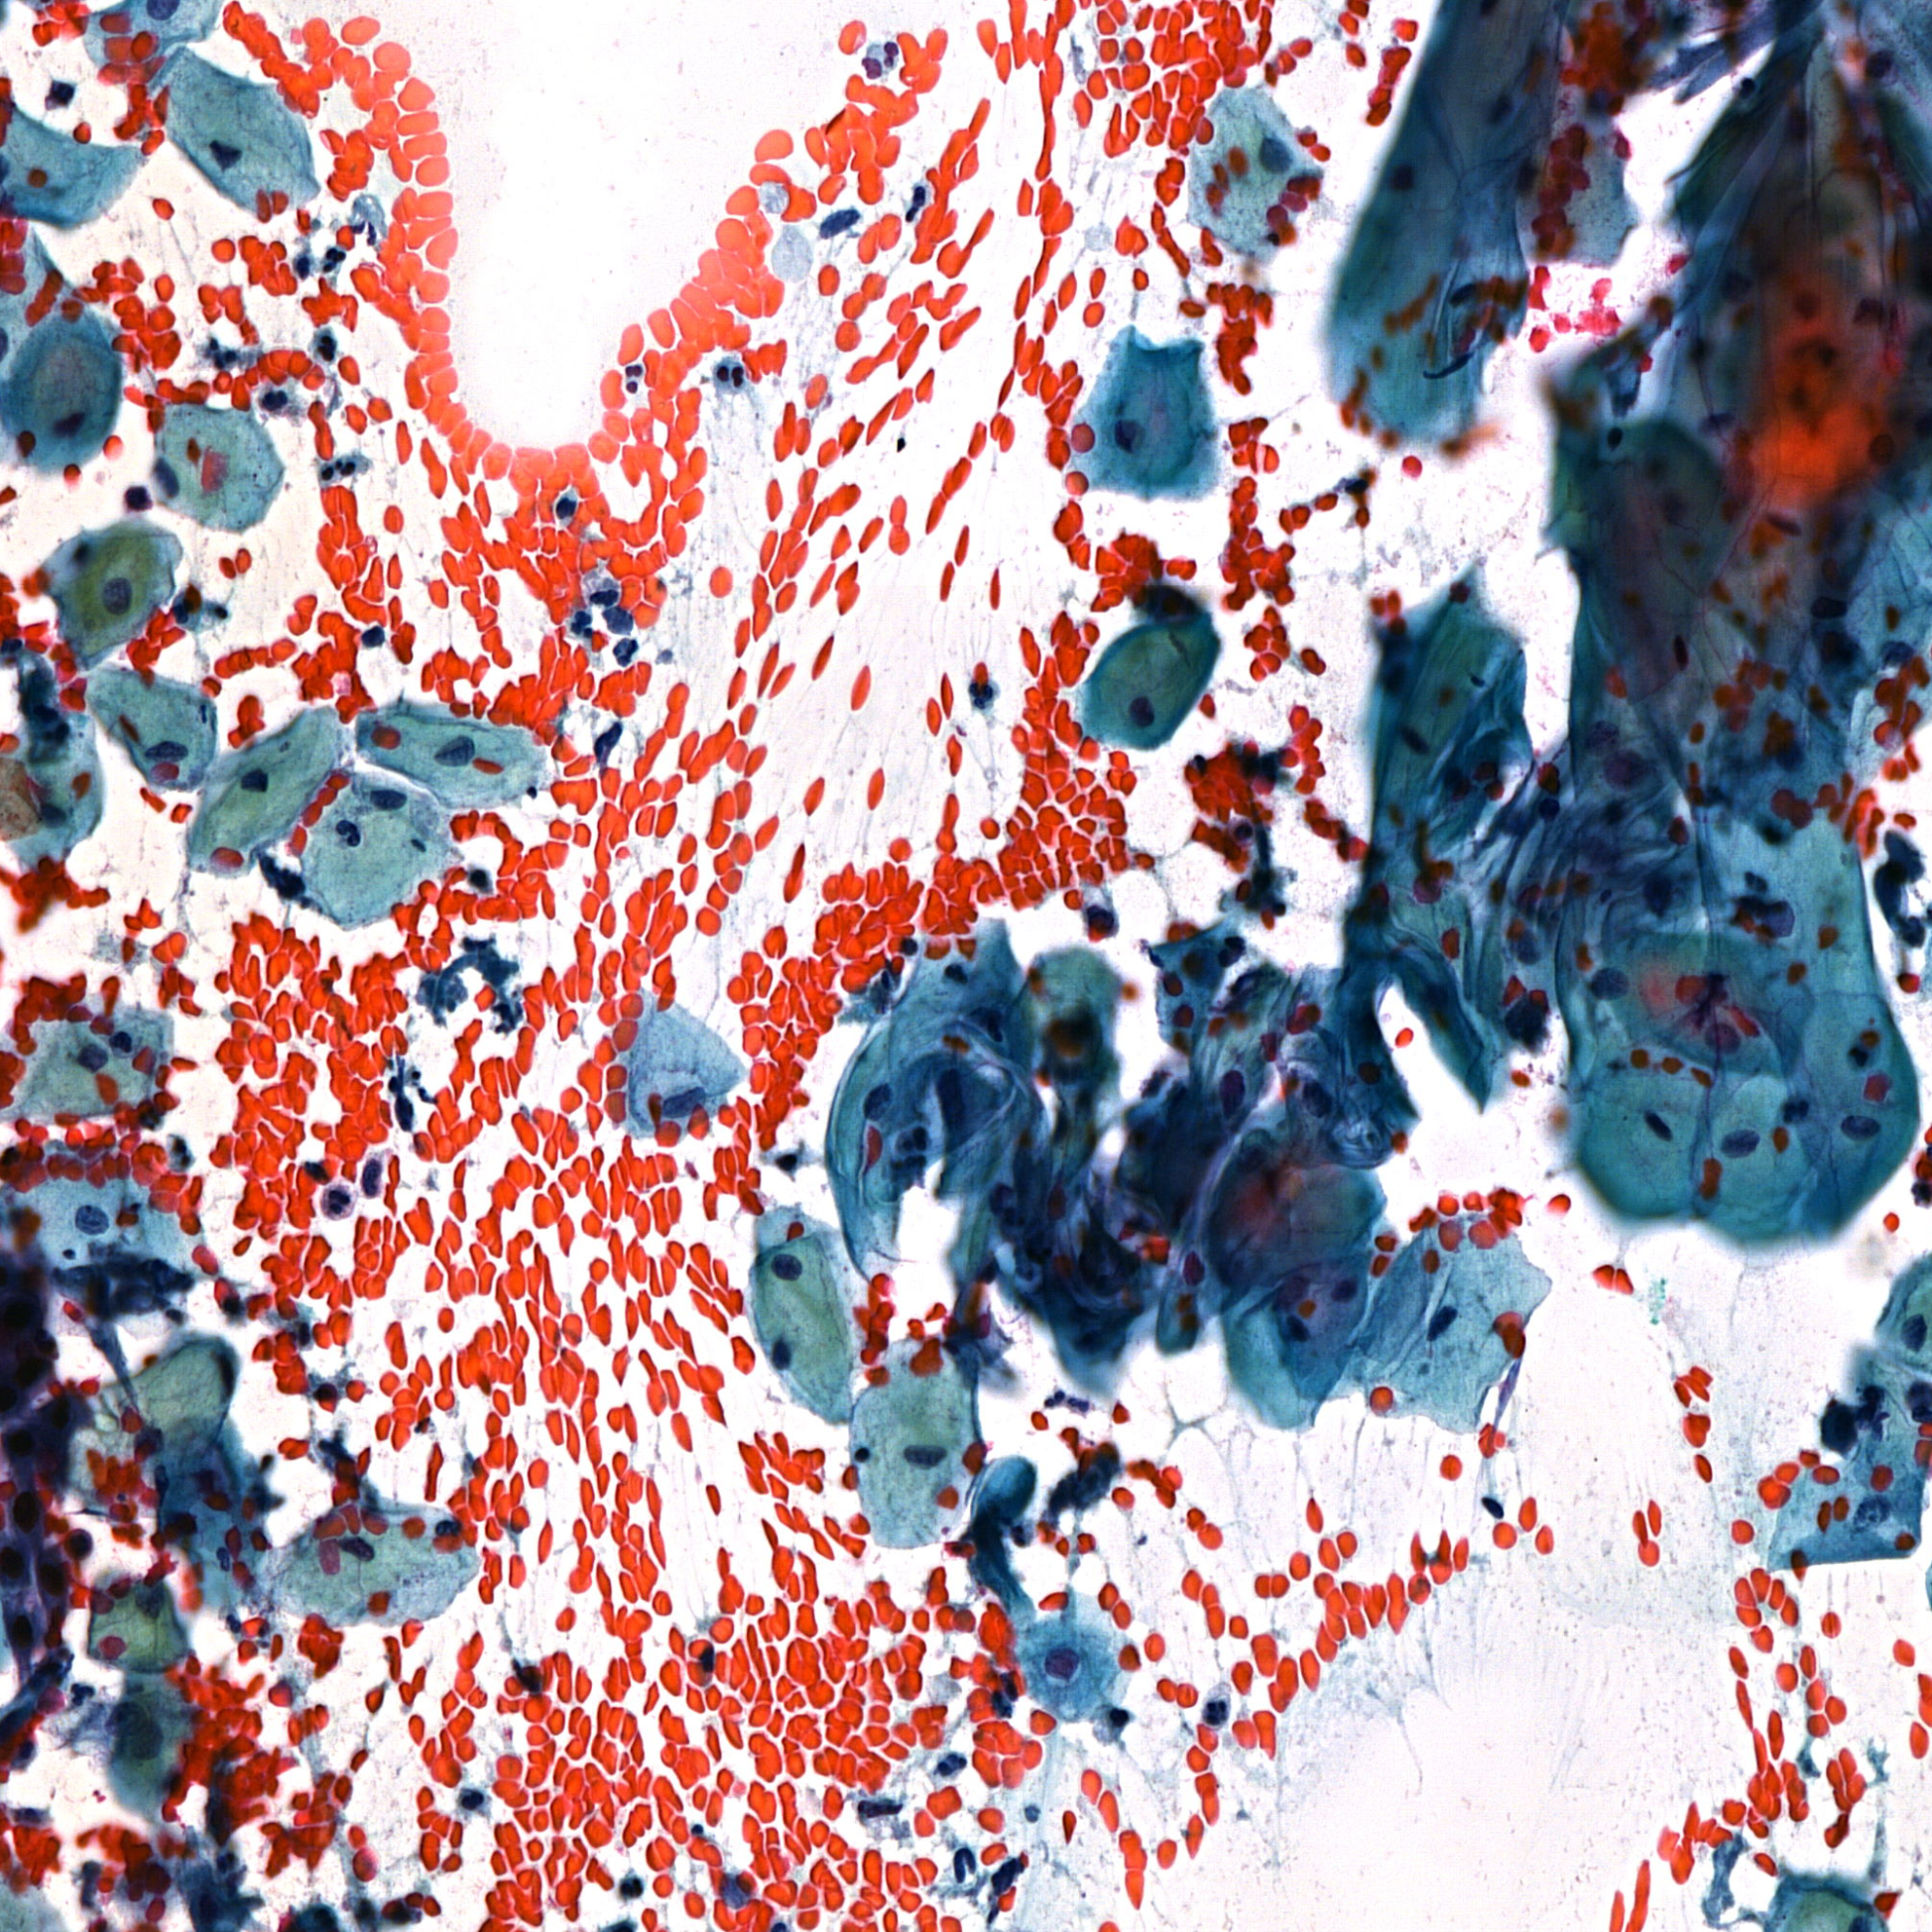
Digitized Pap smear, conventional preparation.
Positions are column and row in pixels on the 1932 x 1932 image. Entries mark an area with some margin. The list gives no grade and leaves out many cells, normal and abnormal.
No epithelial abnormality (NILM): column 66, row 191; column 56, row 400; column 1149, row 417; column 217, row 468; column 365, row 852; column 118, row 1232; column 1838, row 1417